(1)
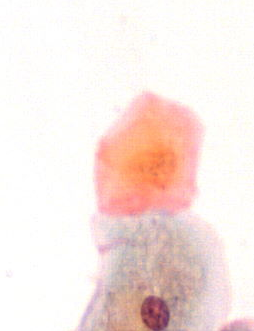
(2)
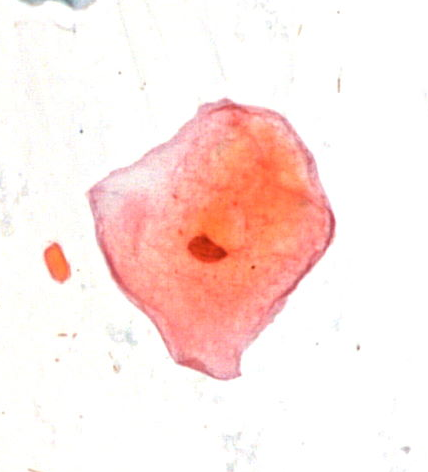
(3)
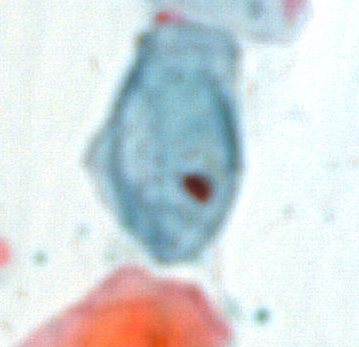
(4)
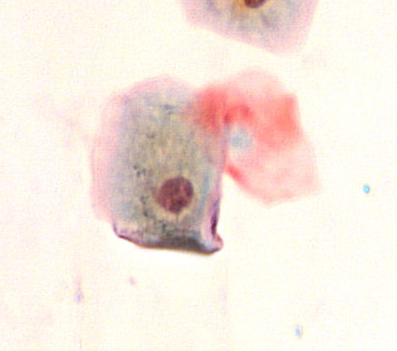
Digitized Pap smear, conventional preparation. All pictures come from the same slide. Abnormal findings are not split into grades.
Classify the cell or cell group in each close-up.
Image 1: unsuitable for assessment
Image 2: no epithelial abnormality (NILM)
Image 3: unsuitable for assessment
Image 4: no epithelial abnormality (NILM)